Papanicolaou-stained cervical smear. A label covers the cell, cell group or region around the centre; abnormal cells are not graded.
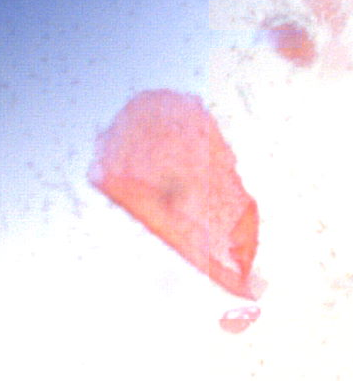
Screening result: unsuitable for assessment